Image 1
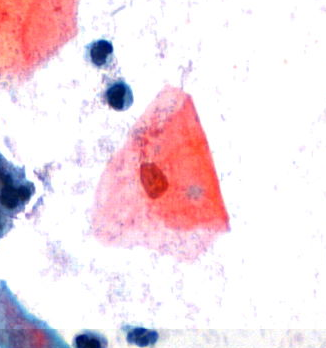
Conventional Pap smear, Papanicolaou stain, scanned with a 20x objective.
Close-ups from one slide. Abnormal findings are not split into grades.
{"screening_result": "normal cells (NILM)"}
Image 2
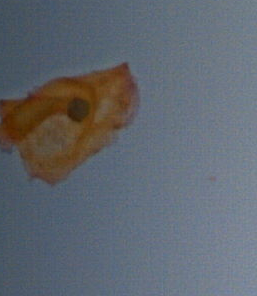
{"screening_result": "normal cells (NILM)"}
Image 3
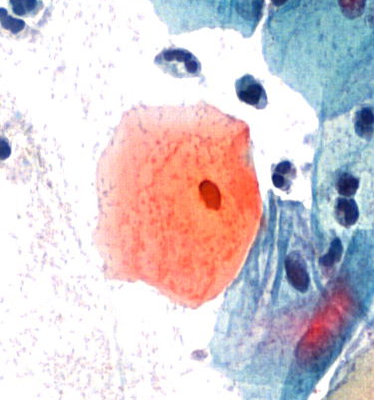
{"screening_result": "normal cells (NILM)"}
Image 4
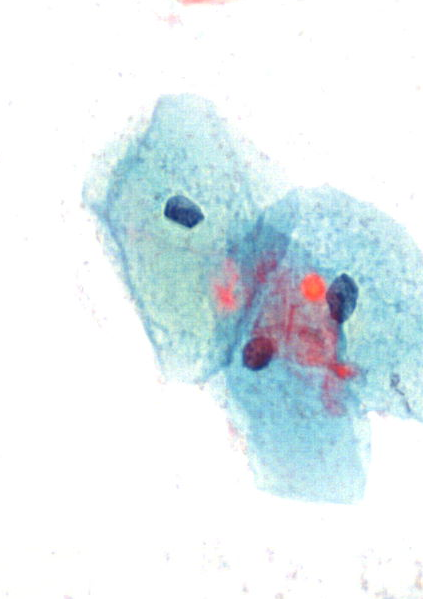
{"screening_result": "normal cells (NILM)"}
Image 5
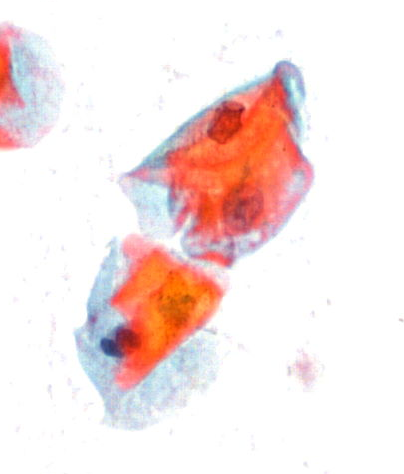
{"screening_result": "normal cells (NILM)"}
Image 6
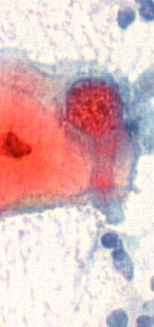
{"screening_result": "abnormal cells (epithelial cell abnormality)"}
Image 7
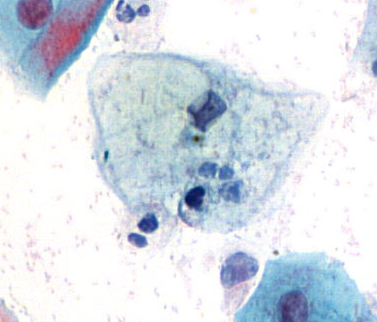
{"screening_result": "normal cells (NILM)"}
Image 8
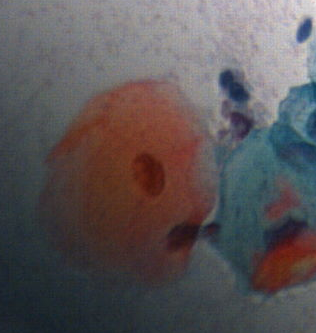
{"screening_result": "normal cells (NILM)"}